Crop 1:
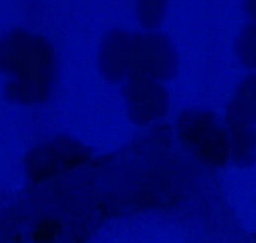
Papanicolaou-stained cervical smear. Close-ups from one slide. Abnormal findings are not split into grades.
{"screening_result": "not interpretable"}
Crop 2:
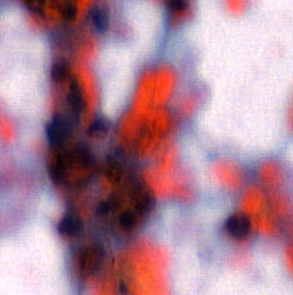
{"screening_result": "abnormal cells (epithelial cell abnormality)"}
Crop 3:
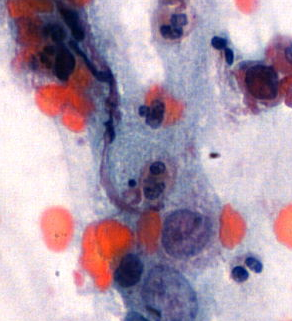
{"screening_result": "abnormal cells (epithelial cell abnormality)"}
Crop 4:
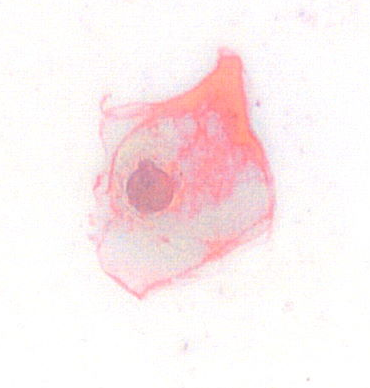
{"screening_result": "abnormal cells (epithelial cell abnormality)"}
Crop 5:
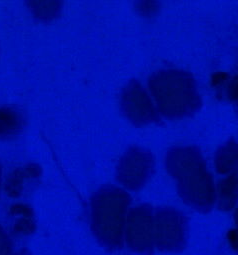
{"screening_result": "not interpretable"}
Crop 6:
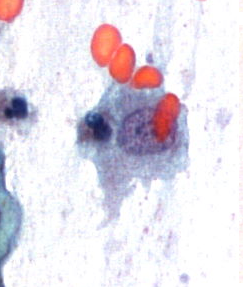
{"screening_result": "abnormal cells (epithelial cell abnormality)"}
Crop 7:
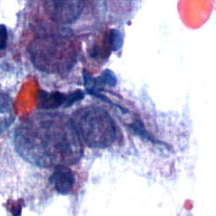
{"screening_result": "abnormal cells (epithelial cell abnormality)"}
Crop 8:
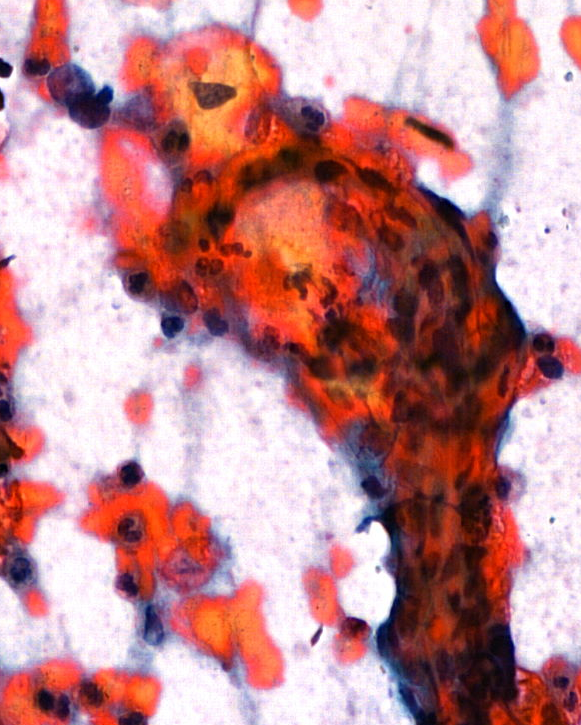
{"screening_result": "abnormal cells (epithelial cell abnormality)"}